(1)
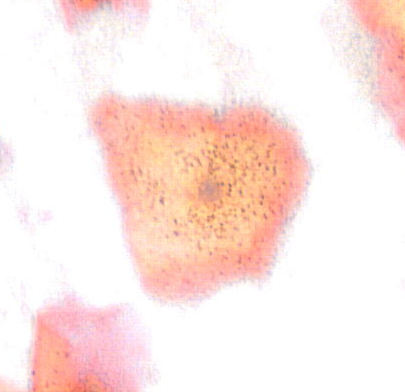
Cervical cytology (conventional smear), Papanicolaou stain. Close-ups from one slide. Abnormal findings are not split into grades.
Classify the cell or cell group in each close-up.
Unsuitable for assessment.
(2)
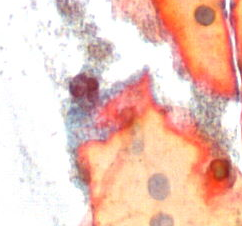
Interpretation: unsuitable for assessment.
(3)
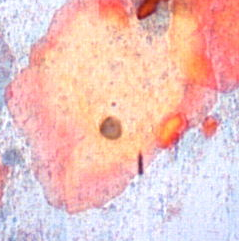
Seen here: normal cells (NILM).